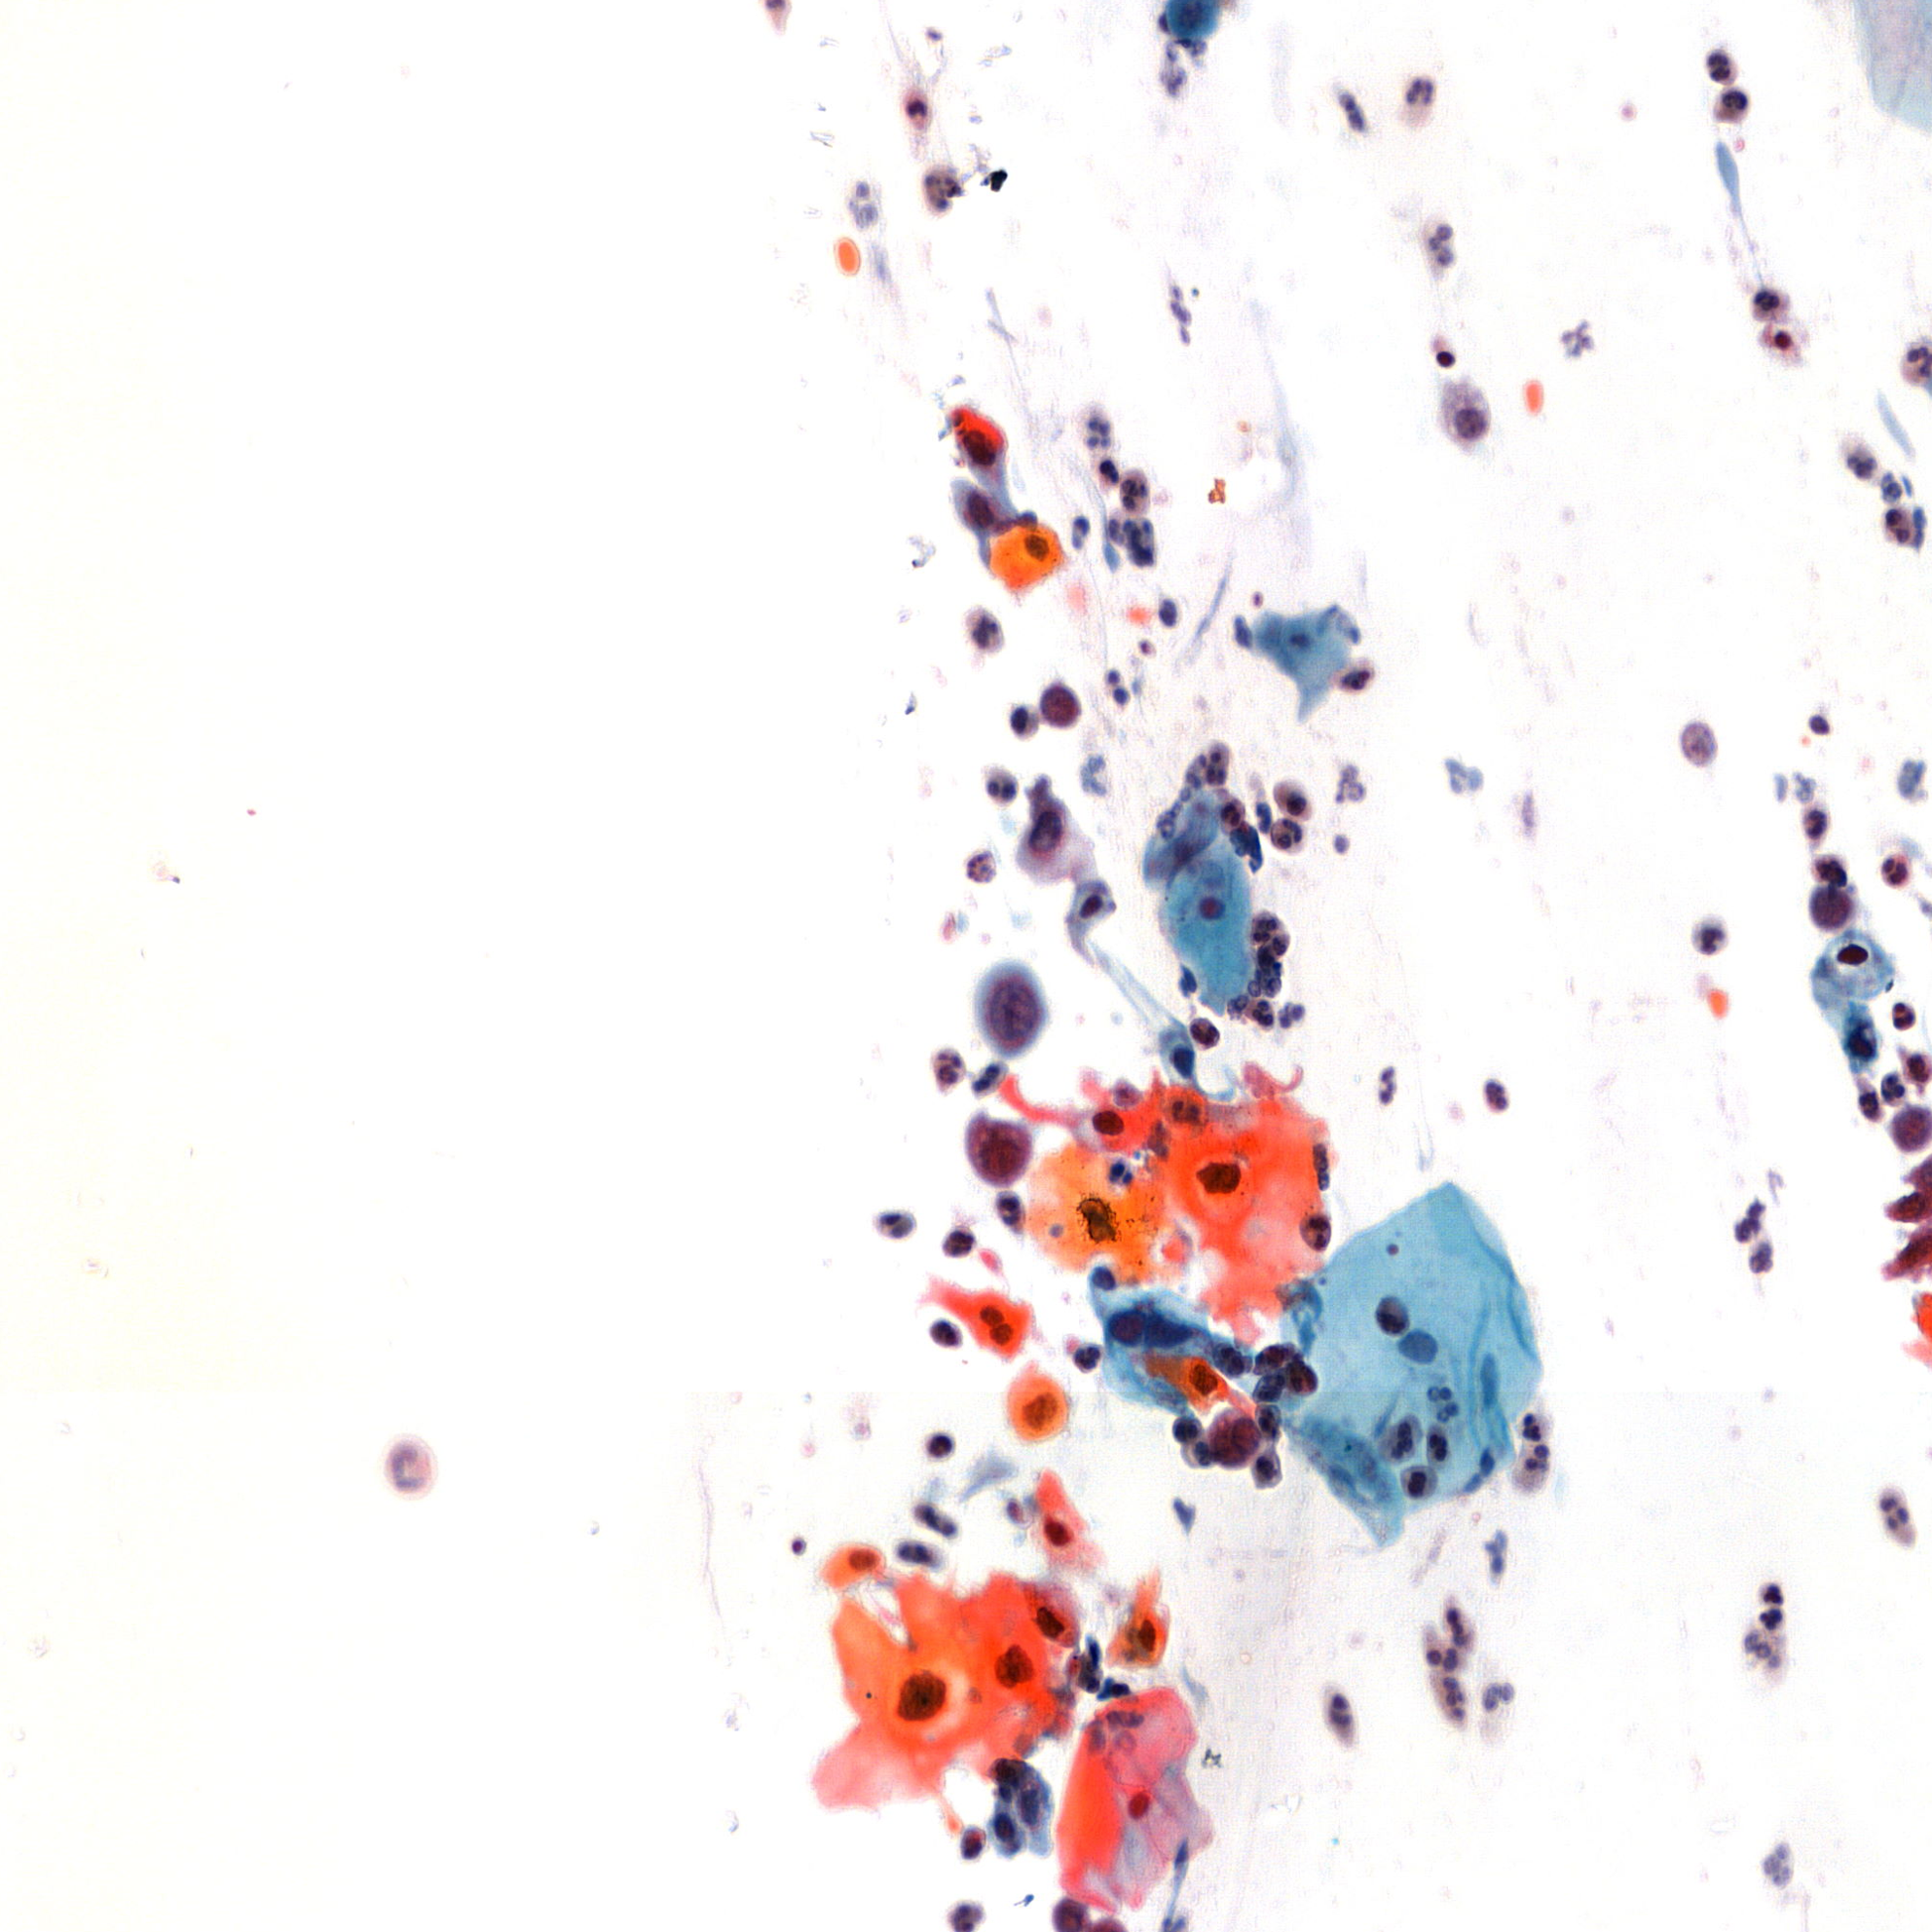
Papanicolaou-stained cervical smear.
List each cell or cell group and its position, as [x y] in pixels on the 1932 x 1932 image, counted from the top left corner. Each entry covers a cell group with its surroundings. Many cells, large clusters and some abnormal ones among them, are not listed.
Epithelial cell abnormality: [1882 975]; [1190 1356]
Normal, NILM: [1295 653]; [1217 901]; [1131 1752]
Not suitable for evaluation: [1916 51]